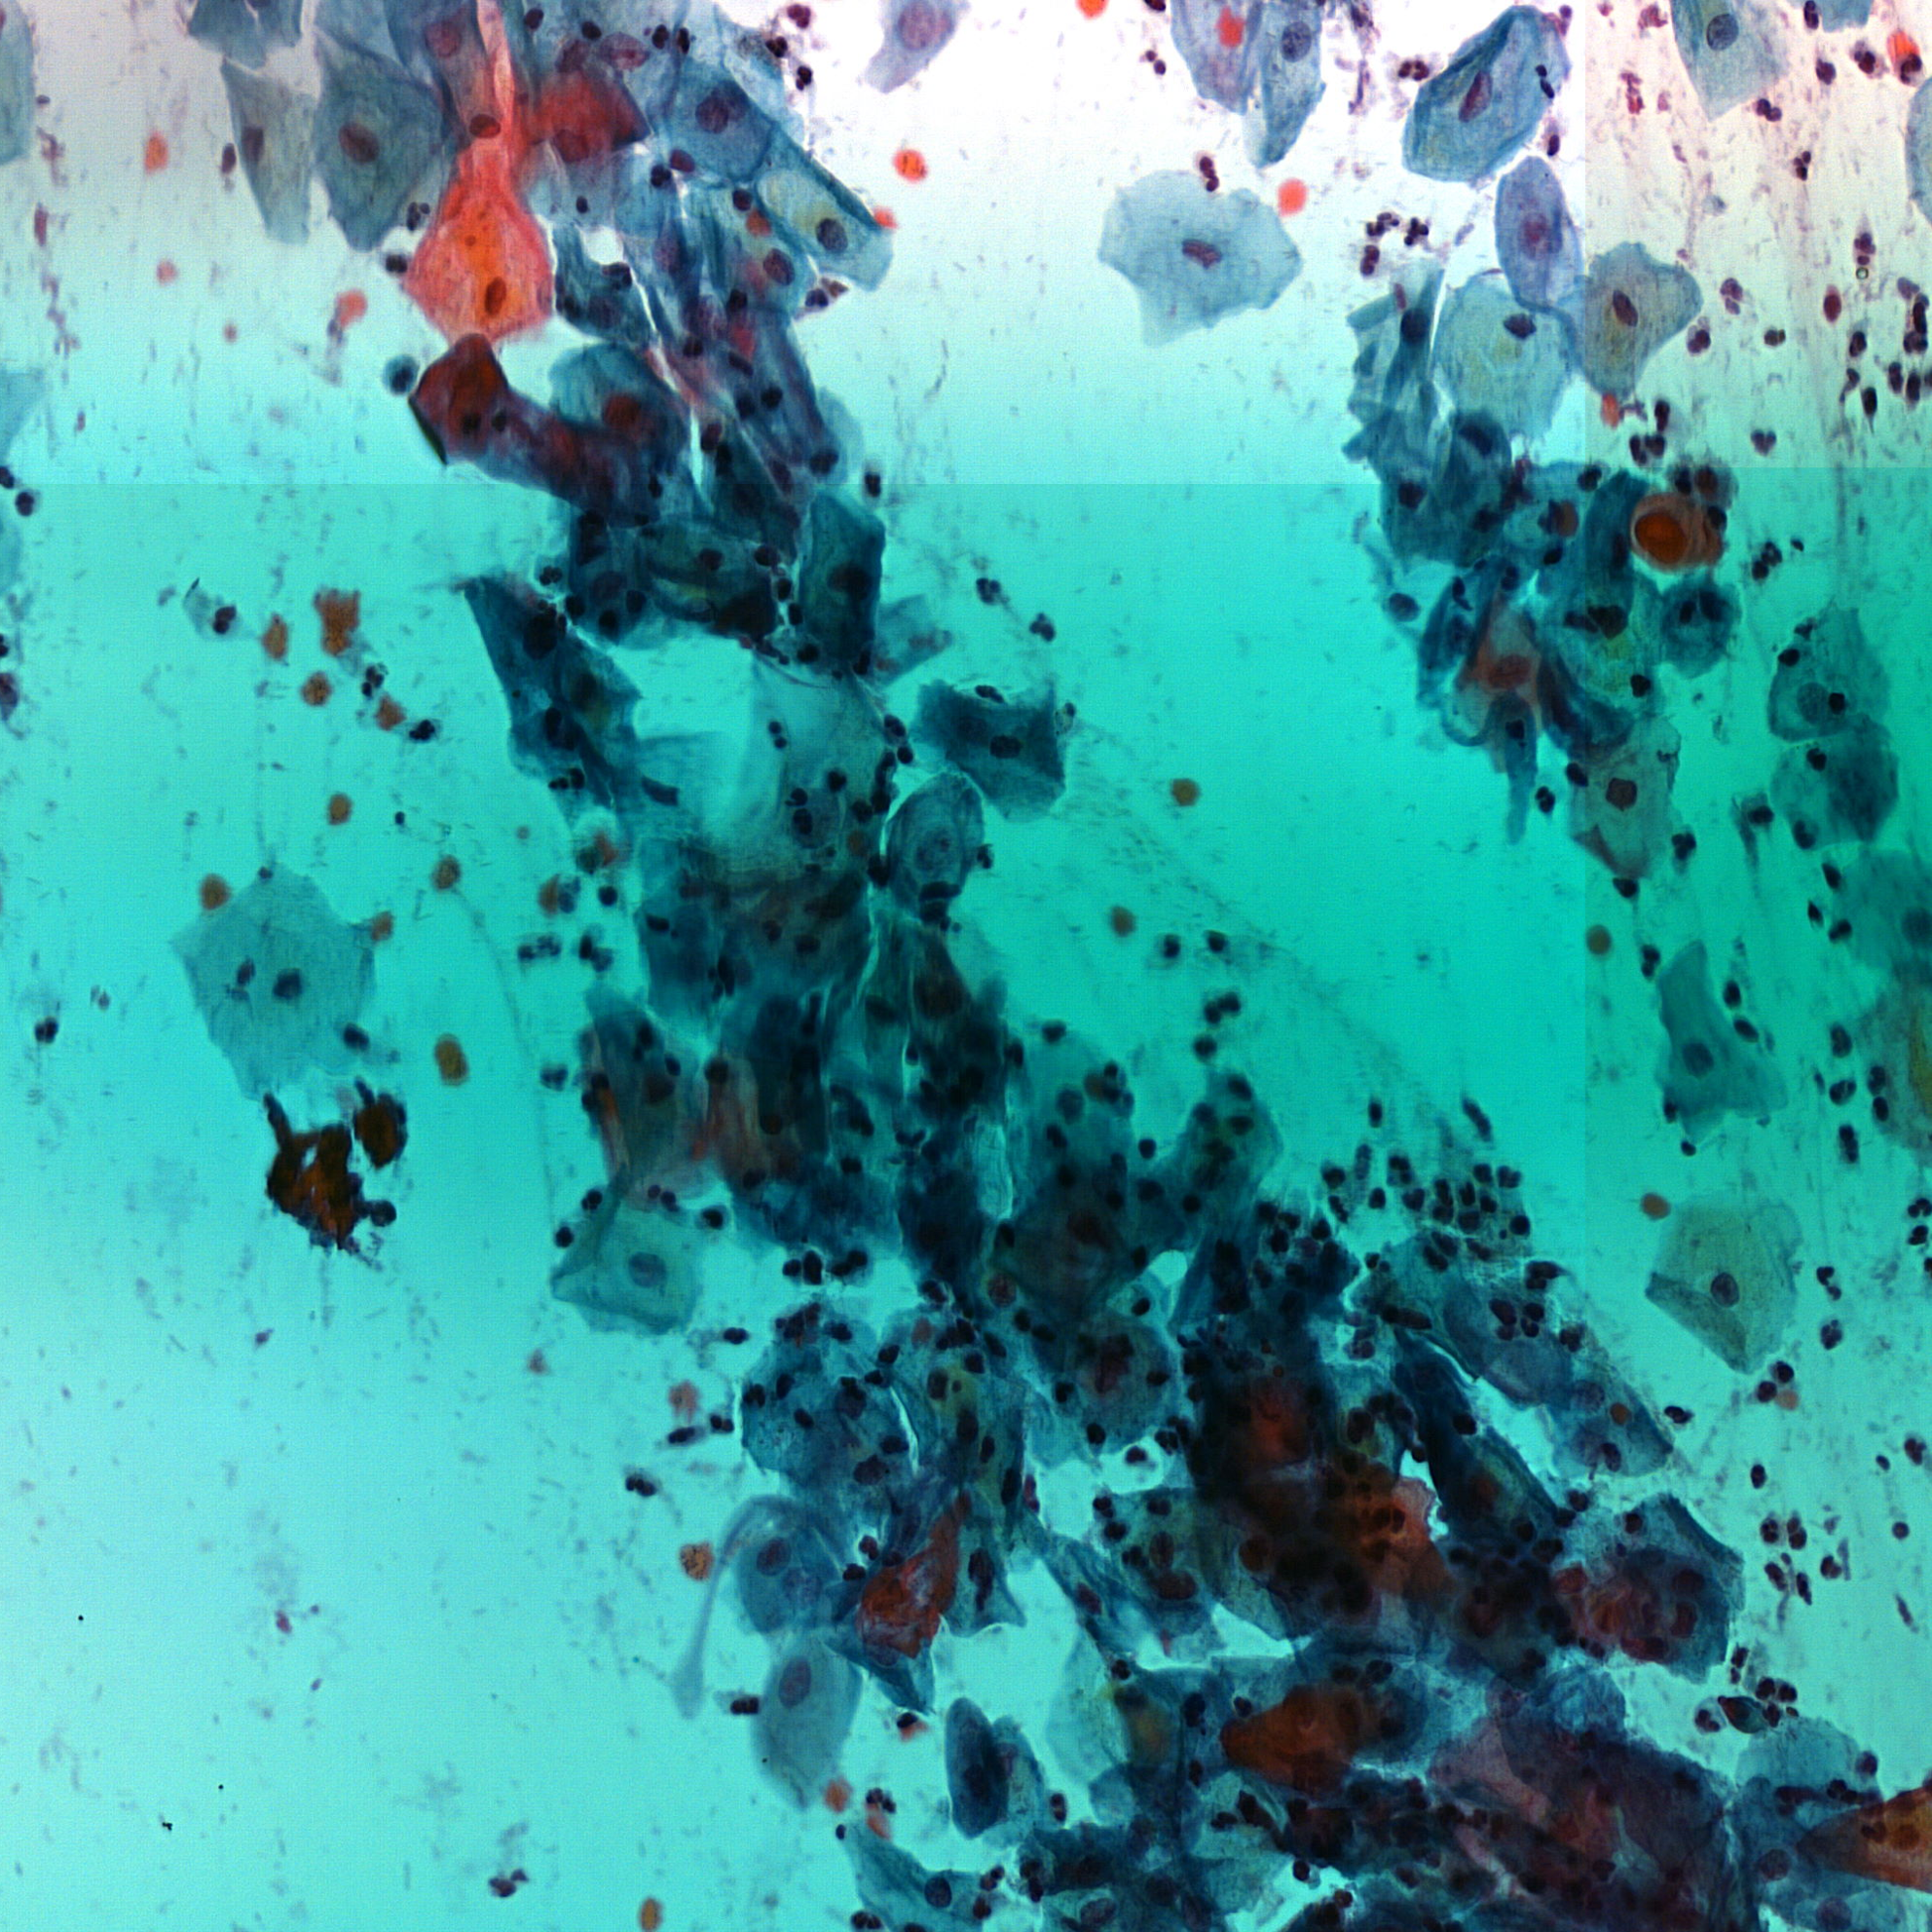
Digitized Pap smear, conventional preparation.
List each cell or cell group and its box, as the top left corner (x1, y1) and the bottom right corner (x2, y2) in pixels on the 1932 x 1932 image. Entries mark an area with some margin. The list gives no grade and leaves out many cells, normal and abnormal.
Abnormal cells (epithelial cell abnormality) at x1=1547, y1=470, x2=1773, y2=685
No epithelial abnormality (NILM) at x1=1385, y1=1292, x2=1648, y2=1563
Not suitable for evaluation at x1=1122, y1=1534, x2=1361, y2=1748
Not suitable for evaluation at x1=1531, y1=1589, x2=1776, y2=1823